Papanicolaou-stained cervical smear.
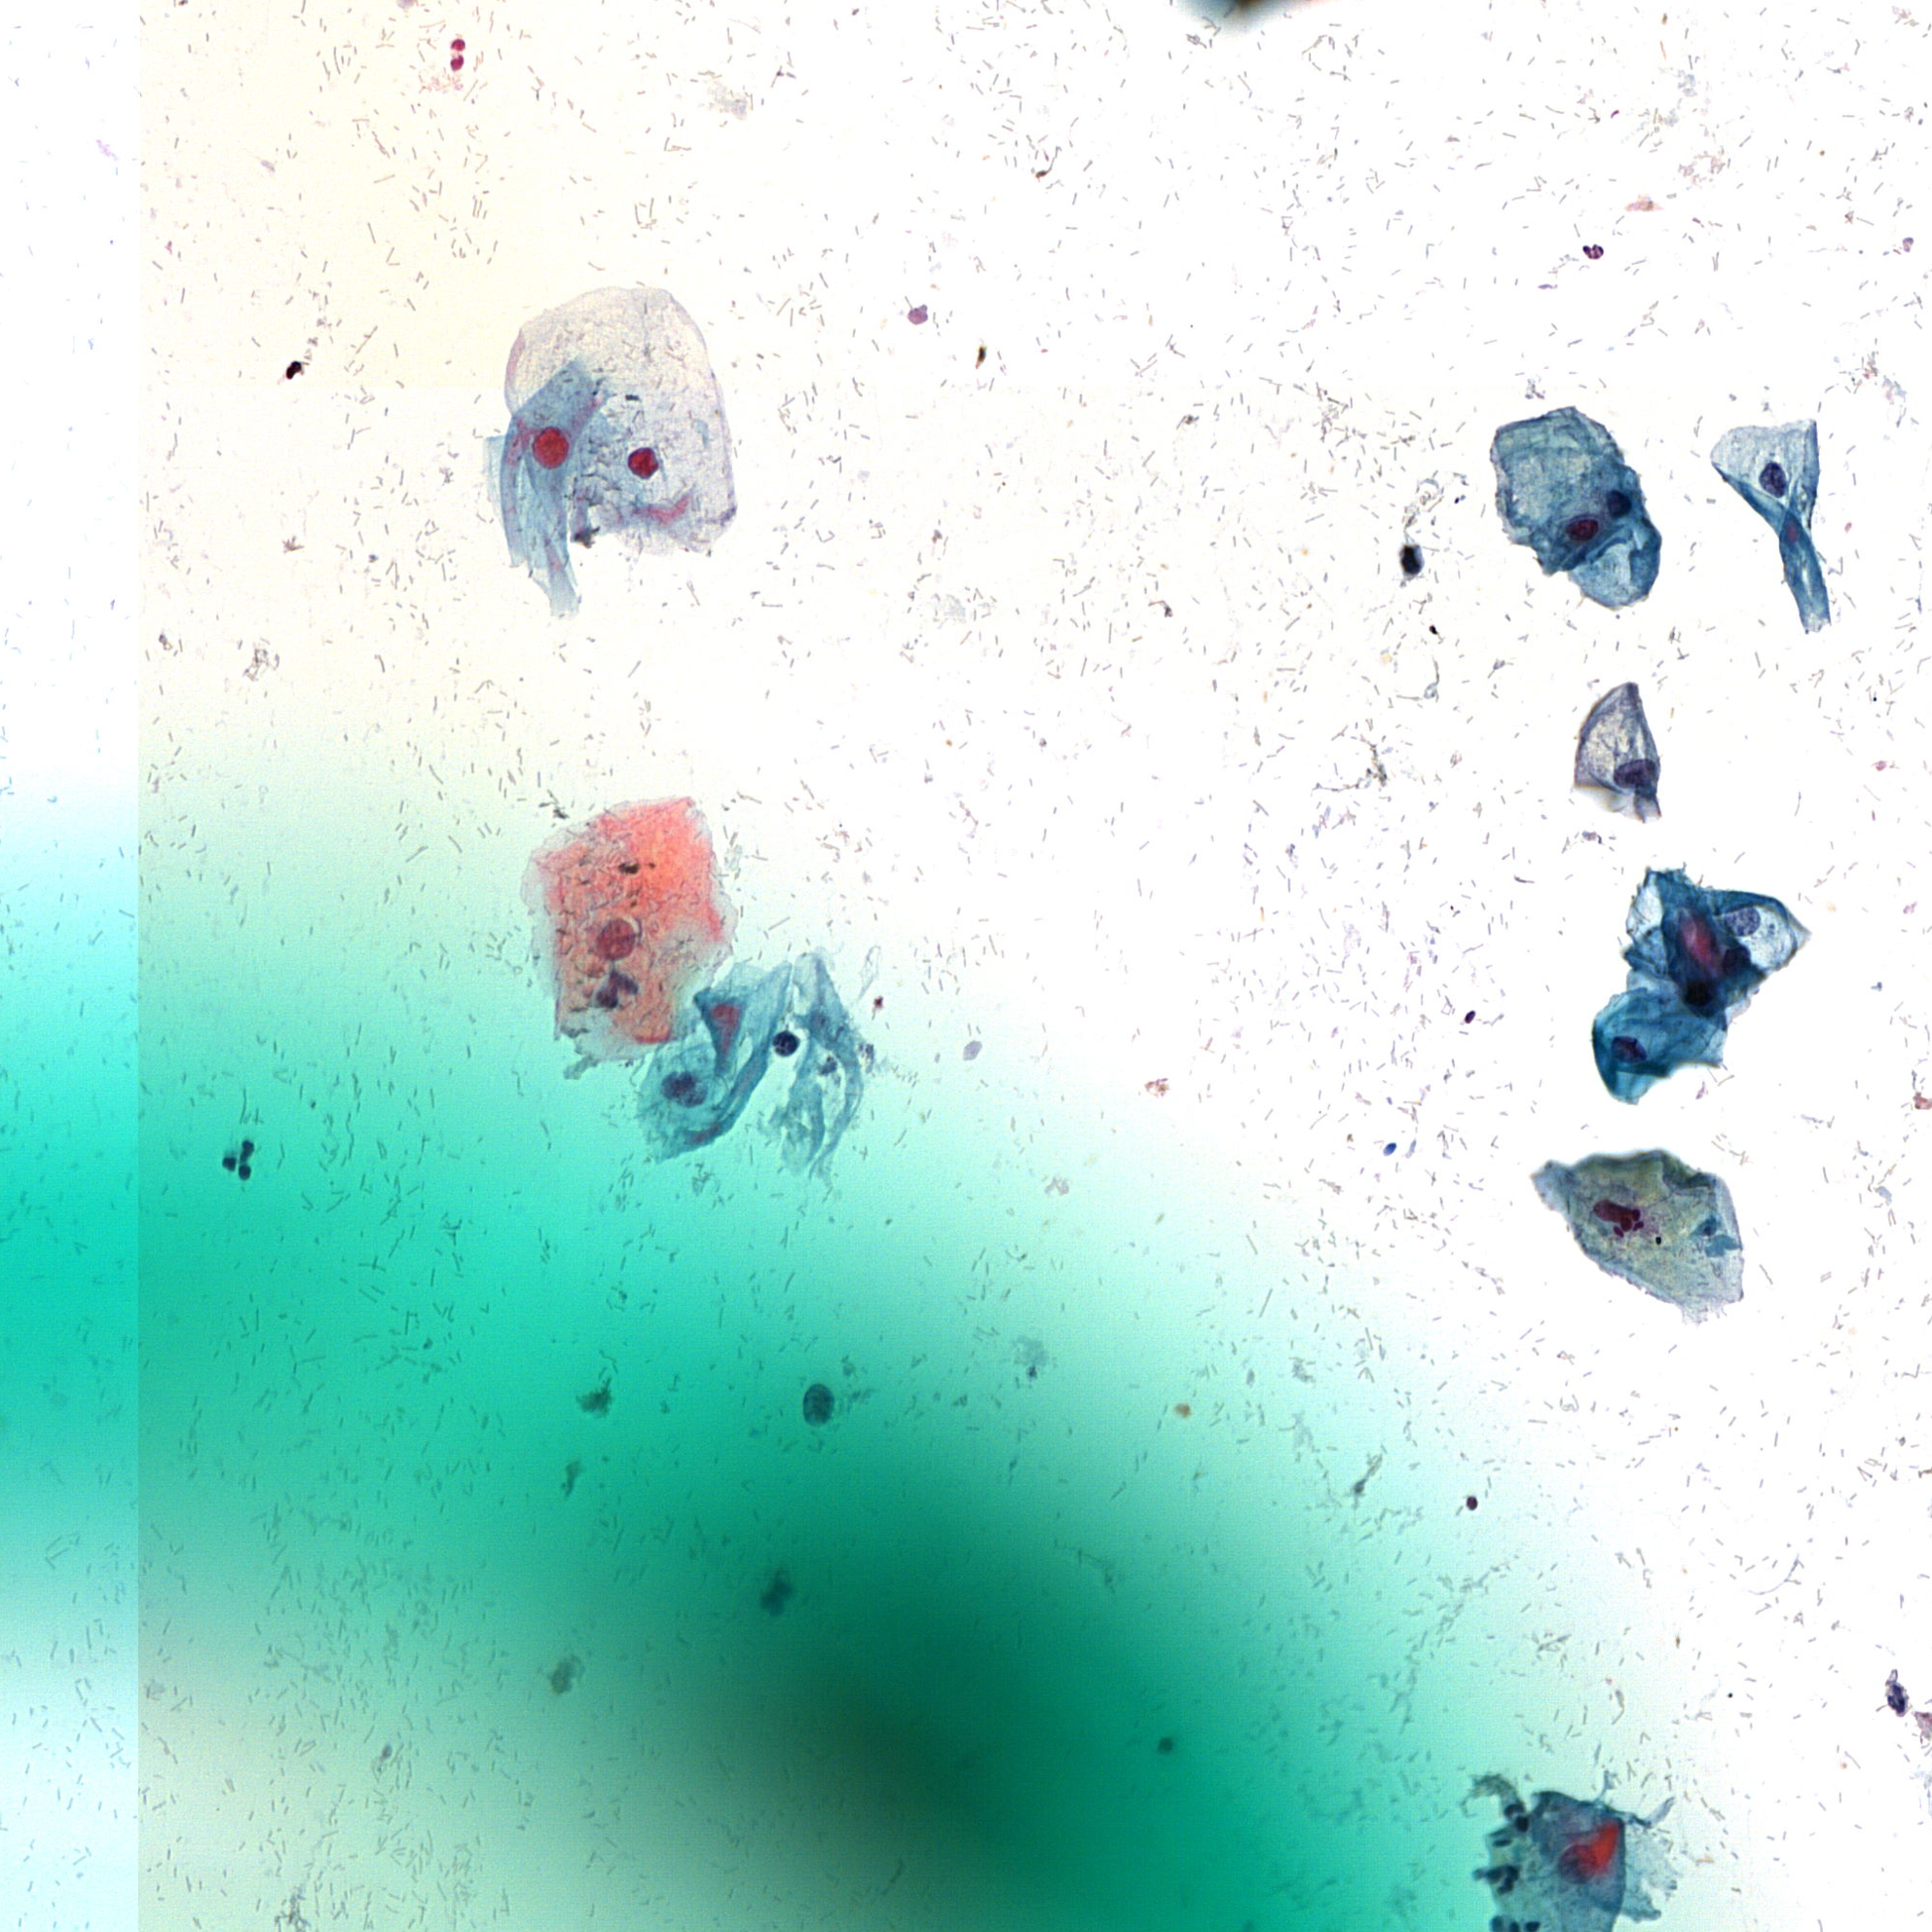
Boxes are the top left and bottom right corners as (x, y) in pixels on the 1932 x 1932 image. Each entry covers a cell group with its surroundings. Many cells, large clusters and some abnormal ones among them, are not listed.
- (1501, 786), (1894, 1189): abnormal cells (epithelial cell abnormality)